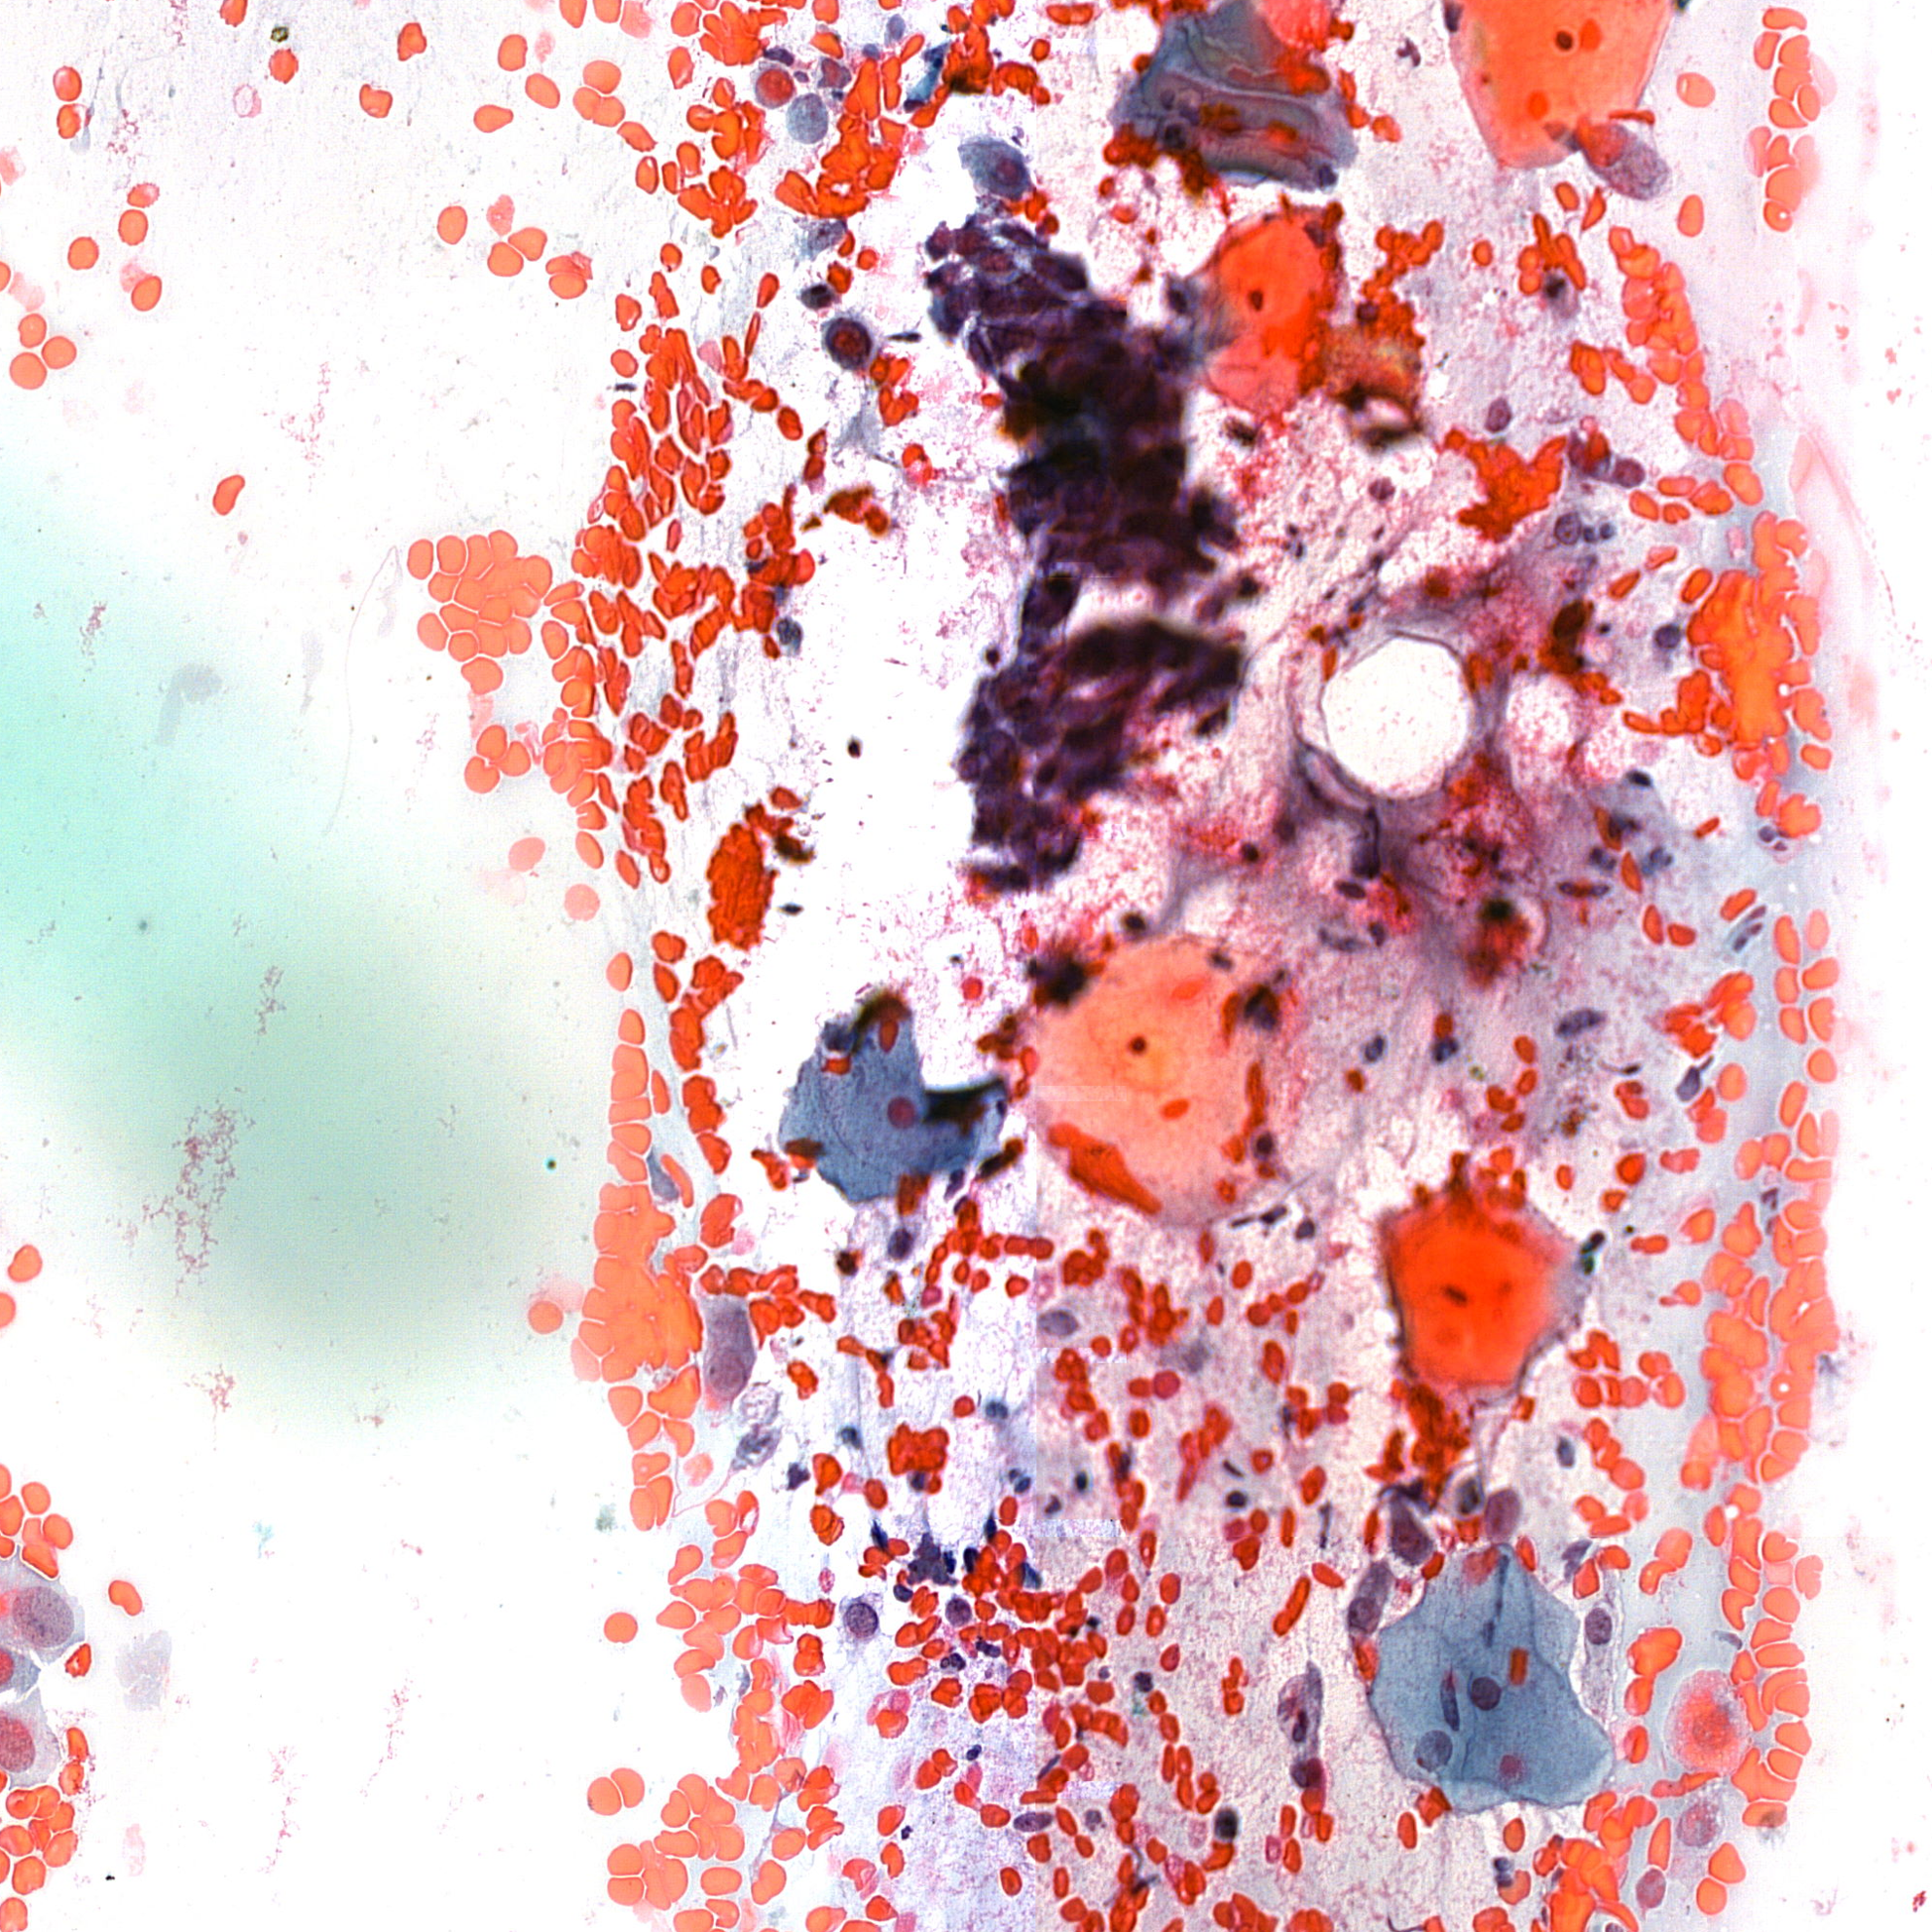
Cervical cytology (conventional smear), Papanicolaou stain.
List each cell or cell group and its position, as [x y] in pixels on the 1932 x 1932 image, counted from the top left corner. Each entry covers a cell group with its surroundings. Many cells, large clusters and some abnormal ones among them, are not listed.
1. Normal cells (NILM): [896 1115]
2. Normal cells (NILM): [1474 1311]
3. Abnormal epithelial cells: [33 1521]
4. Normal cells (NILM): [1481 1691]